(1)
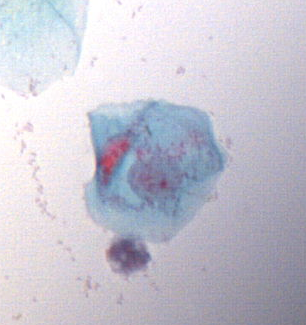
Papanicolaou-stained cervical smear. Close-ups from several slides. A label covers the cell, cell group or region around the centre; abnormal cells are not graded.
Read as epithelial cell abnormality.
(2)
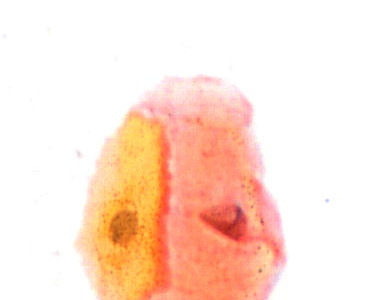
Normal cells (NILM).
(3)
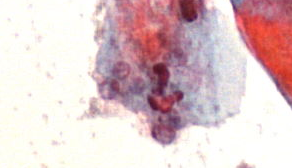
Seen here: not interpretable.